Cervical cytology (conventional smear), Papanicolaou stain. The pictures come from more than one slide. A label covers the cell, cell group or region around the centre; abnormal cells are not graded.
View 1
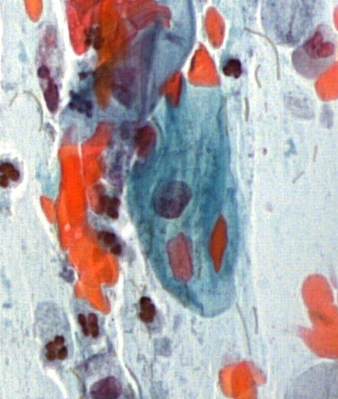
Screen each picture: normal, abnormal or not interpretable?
Read as no epithelial abnormality (NILM).
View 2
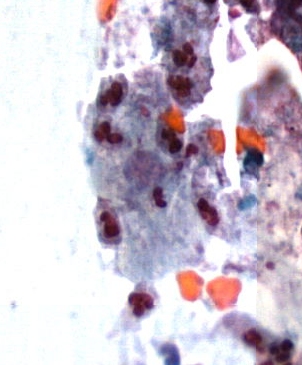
Read as unsuitable for assessment.
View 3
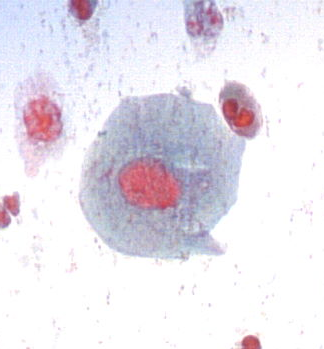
Classified as no epithelial abnormality (NILM).
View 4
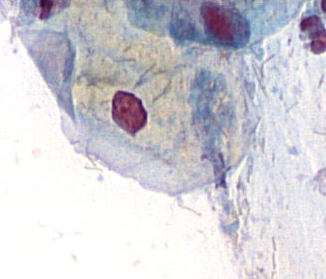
Classified as no epithelial abnormality (NILM).
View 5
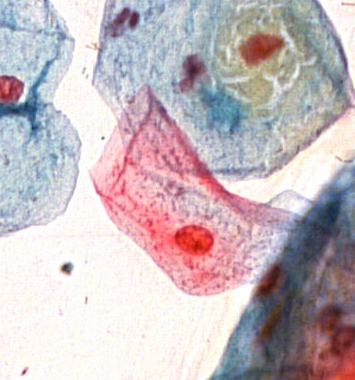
No epithelial abnormality (NILM).